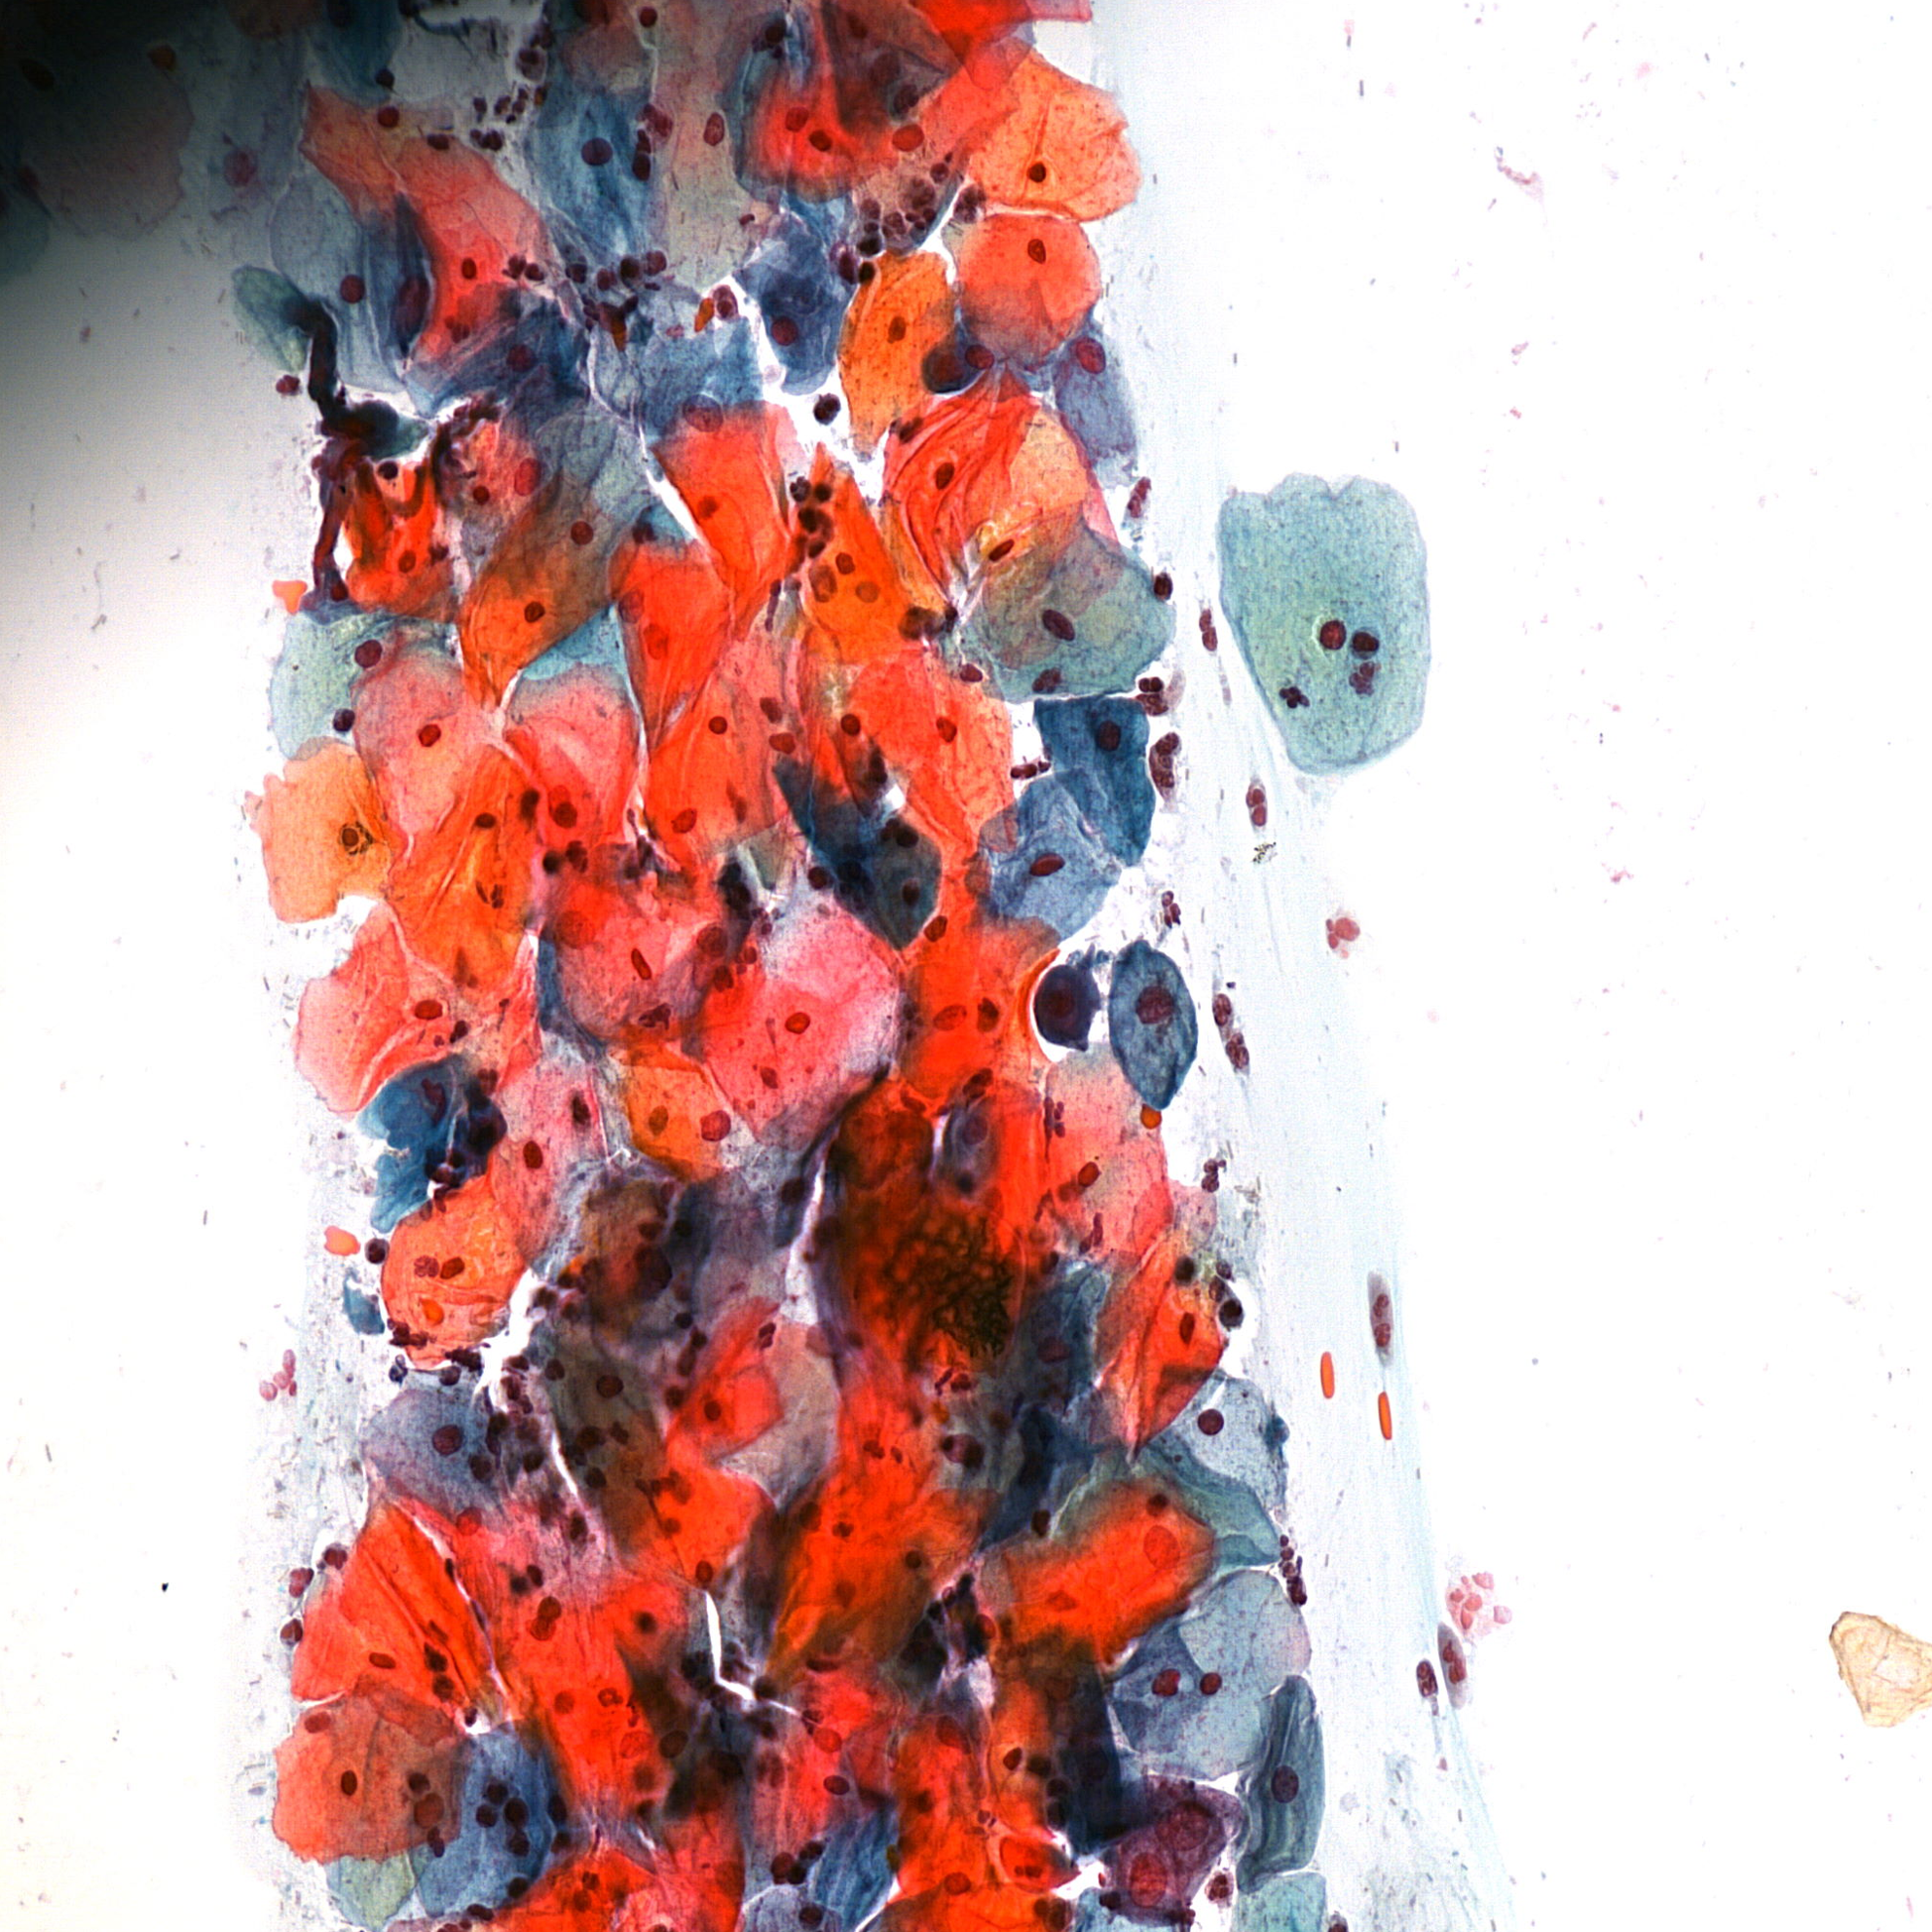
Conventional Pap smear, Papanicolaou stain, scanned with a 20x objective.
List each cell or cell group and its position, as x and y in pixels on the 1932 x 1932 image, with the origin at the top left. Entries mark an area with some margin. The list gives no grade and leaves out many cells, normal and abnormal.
1. Normal, NILM: x=1324, y=626
2. Normal, NILM: x=580, y=664
3. Normal, NILM: x=370, y=681
4. Abnormal epithelial cells: x=1125, y=1043
5. Normal, NILM: x=821, y=1382
6. Normal, NILM: x=472, y=1476
7. Normal, NILM: x=464, y=1804